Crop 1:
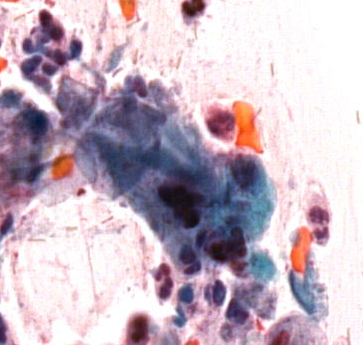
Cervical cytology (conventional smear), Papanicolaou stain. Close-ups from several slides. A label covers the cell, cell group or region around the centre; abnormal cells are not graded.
Not interpretable.
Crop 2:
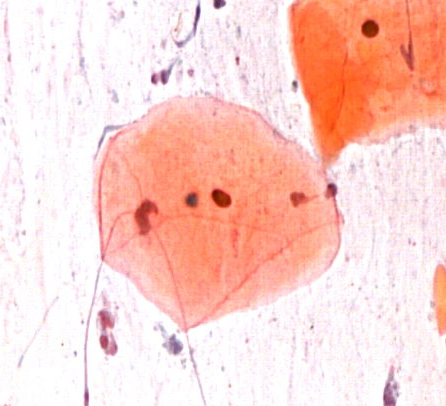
Interpretation: normal cells (NILM).
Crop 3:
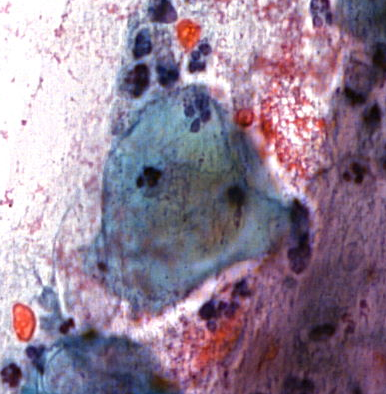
Read as not interpretable.
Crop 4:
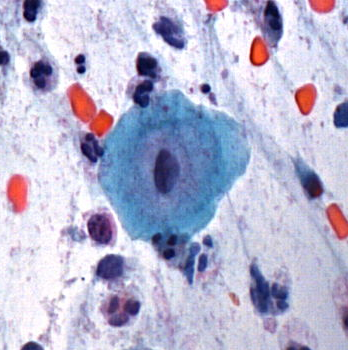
Read as normal cells (NILM).